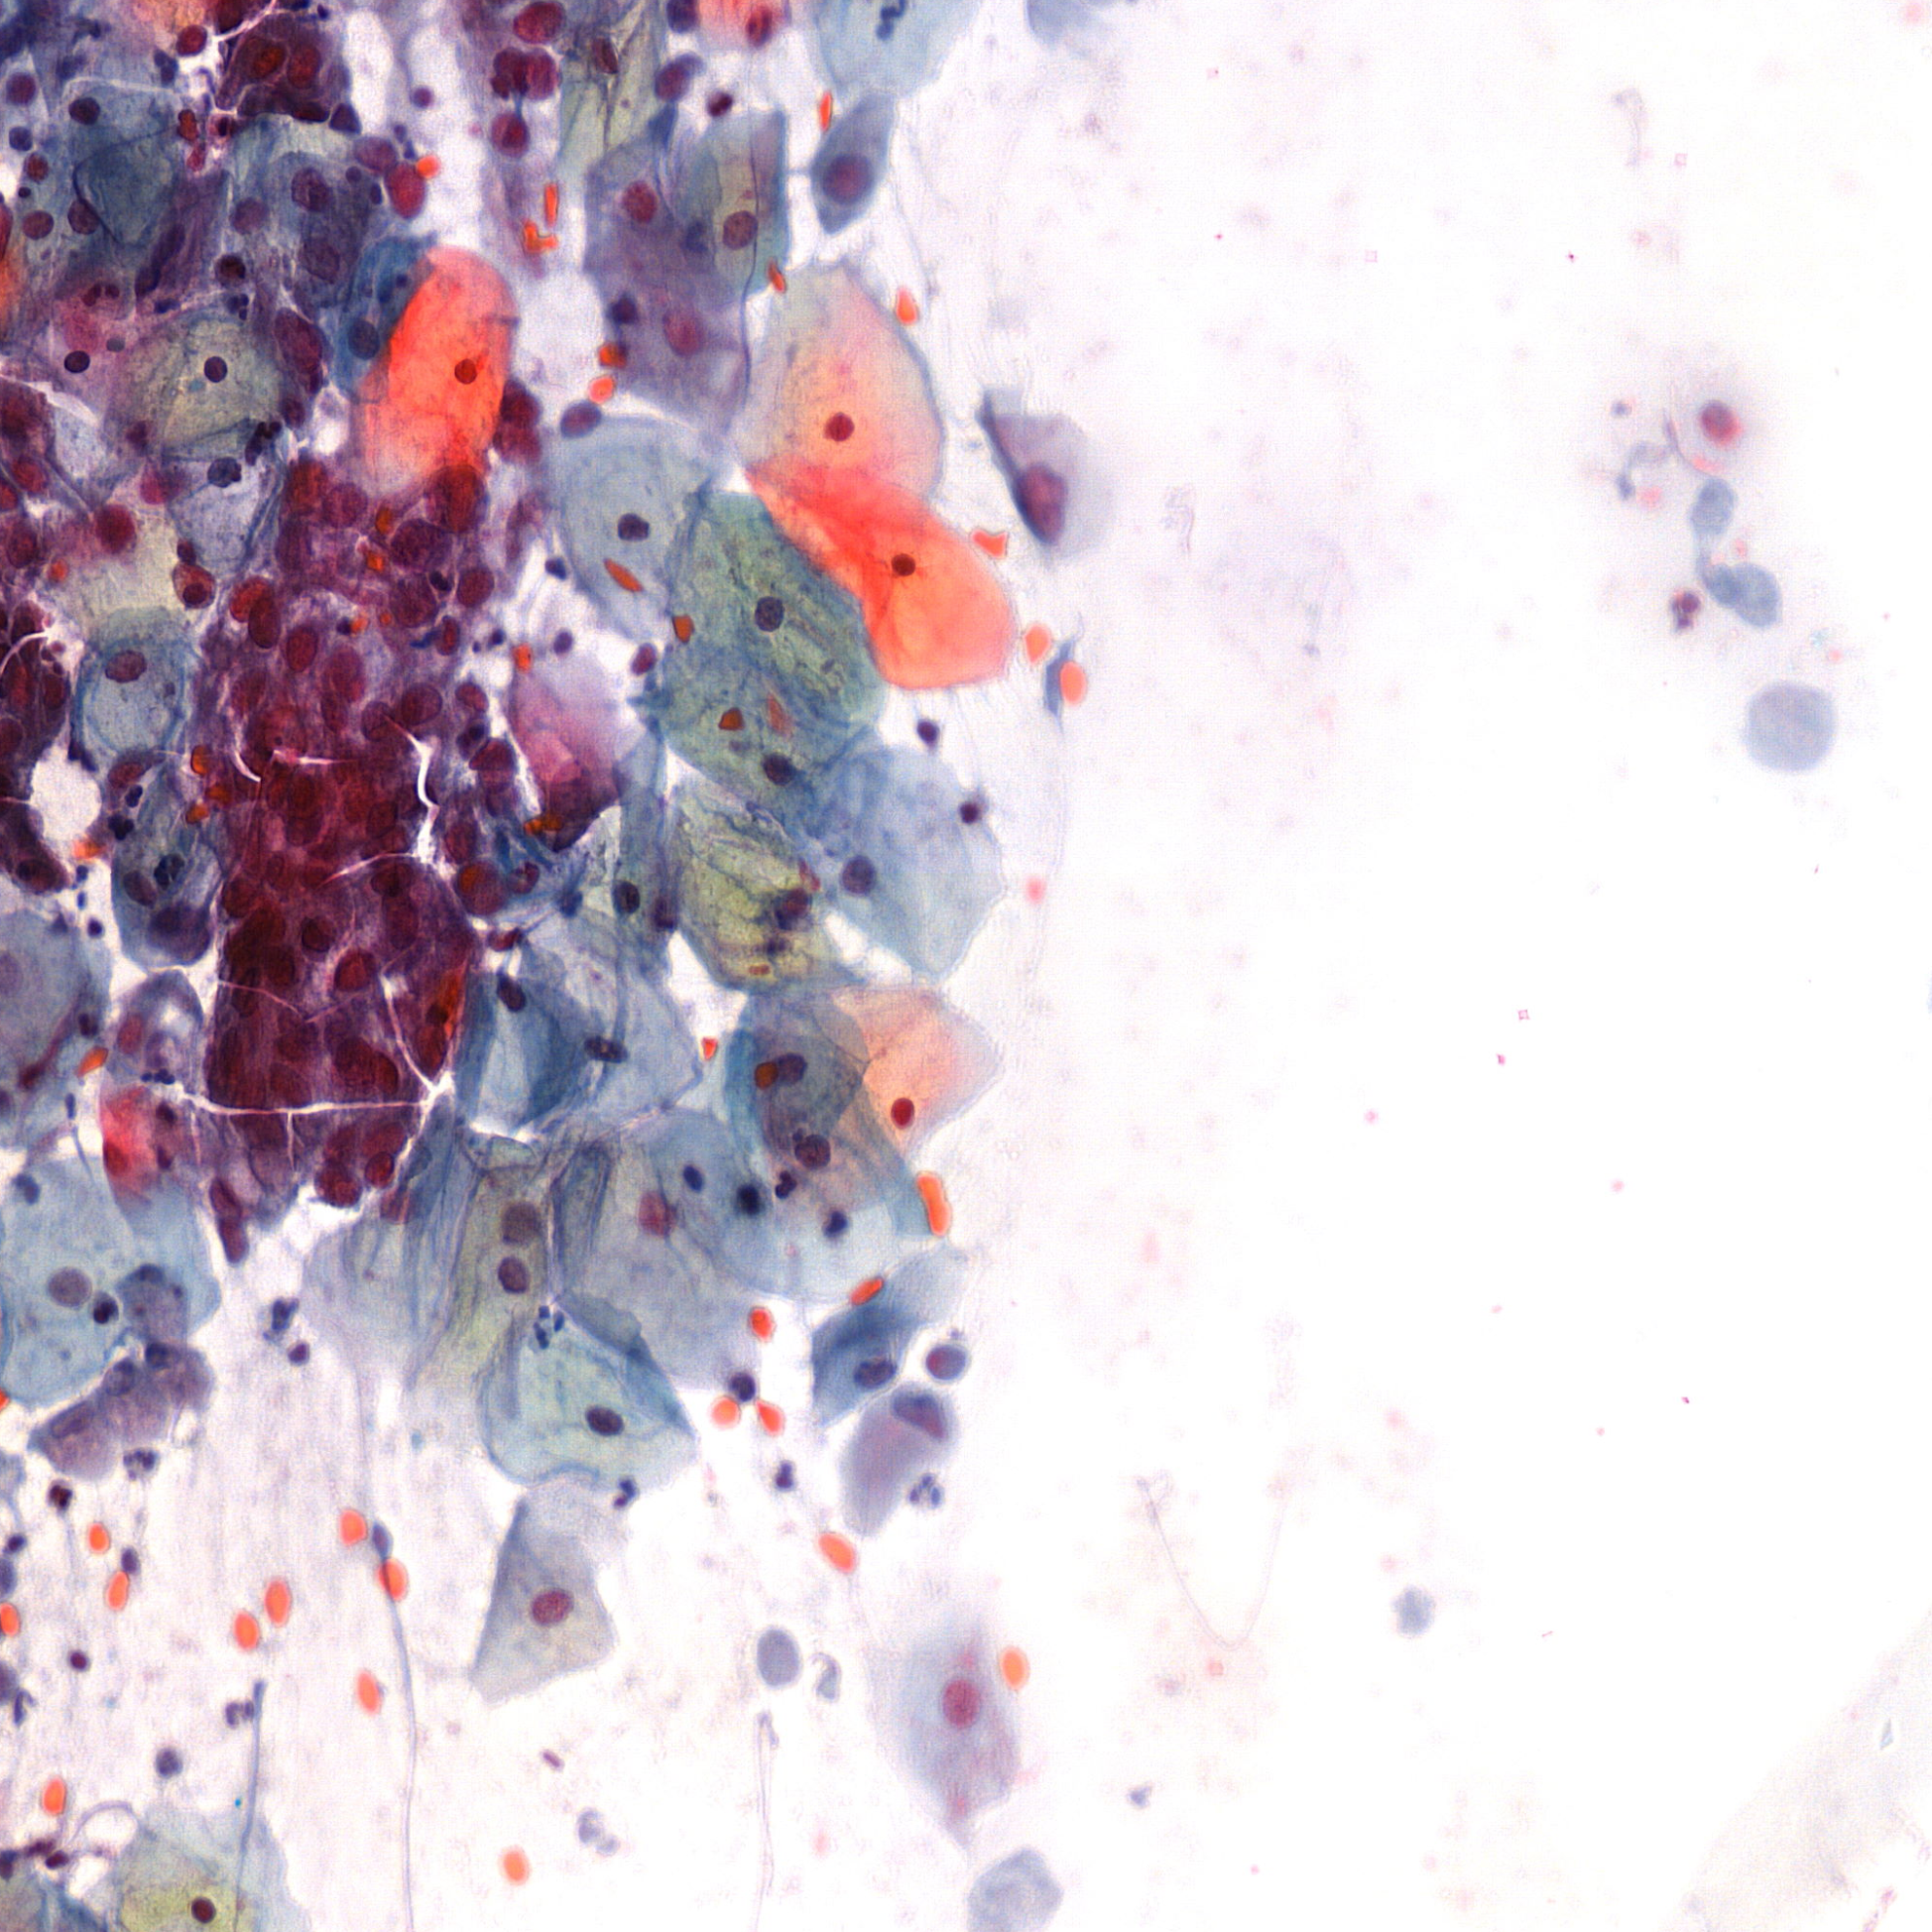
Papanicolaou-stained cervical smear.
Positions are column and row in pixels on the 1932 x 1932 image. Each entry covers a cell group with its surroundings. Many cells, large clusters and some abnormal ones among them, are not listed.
Epithelial cell abnormality: column 271, row 181; column 860, row 1360
Normal, NILM: column 755, row 19; column 24, row 289; column 562, row 726; column 48, row 999; column 848, row 1067; column 19, row 1278; column 143, row 1286